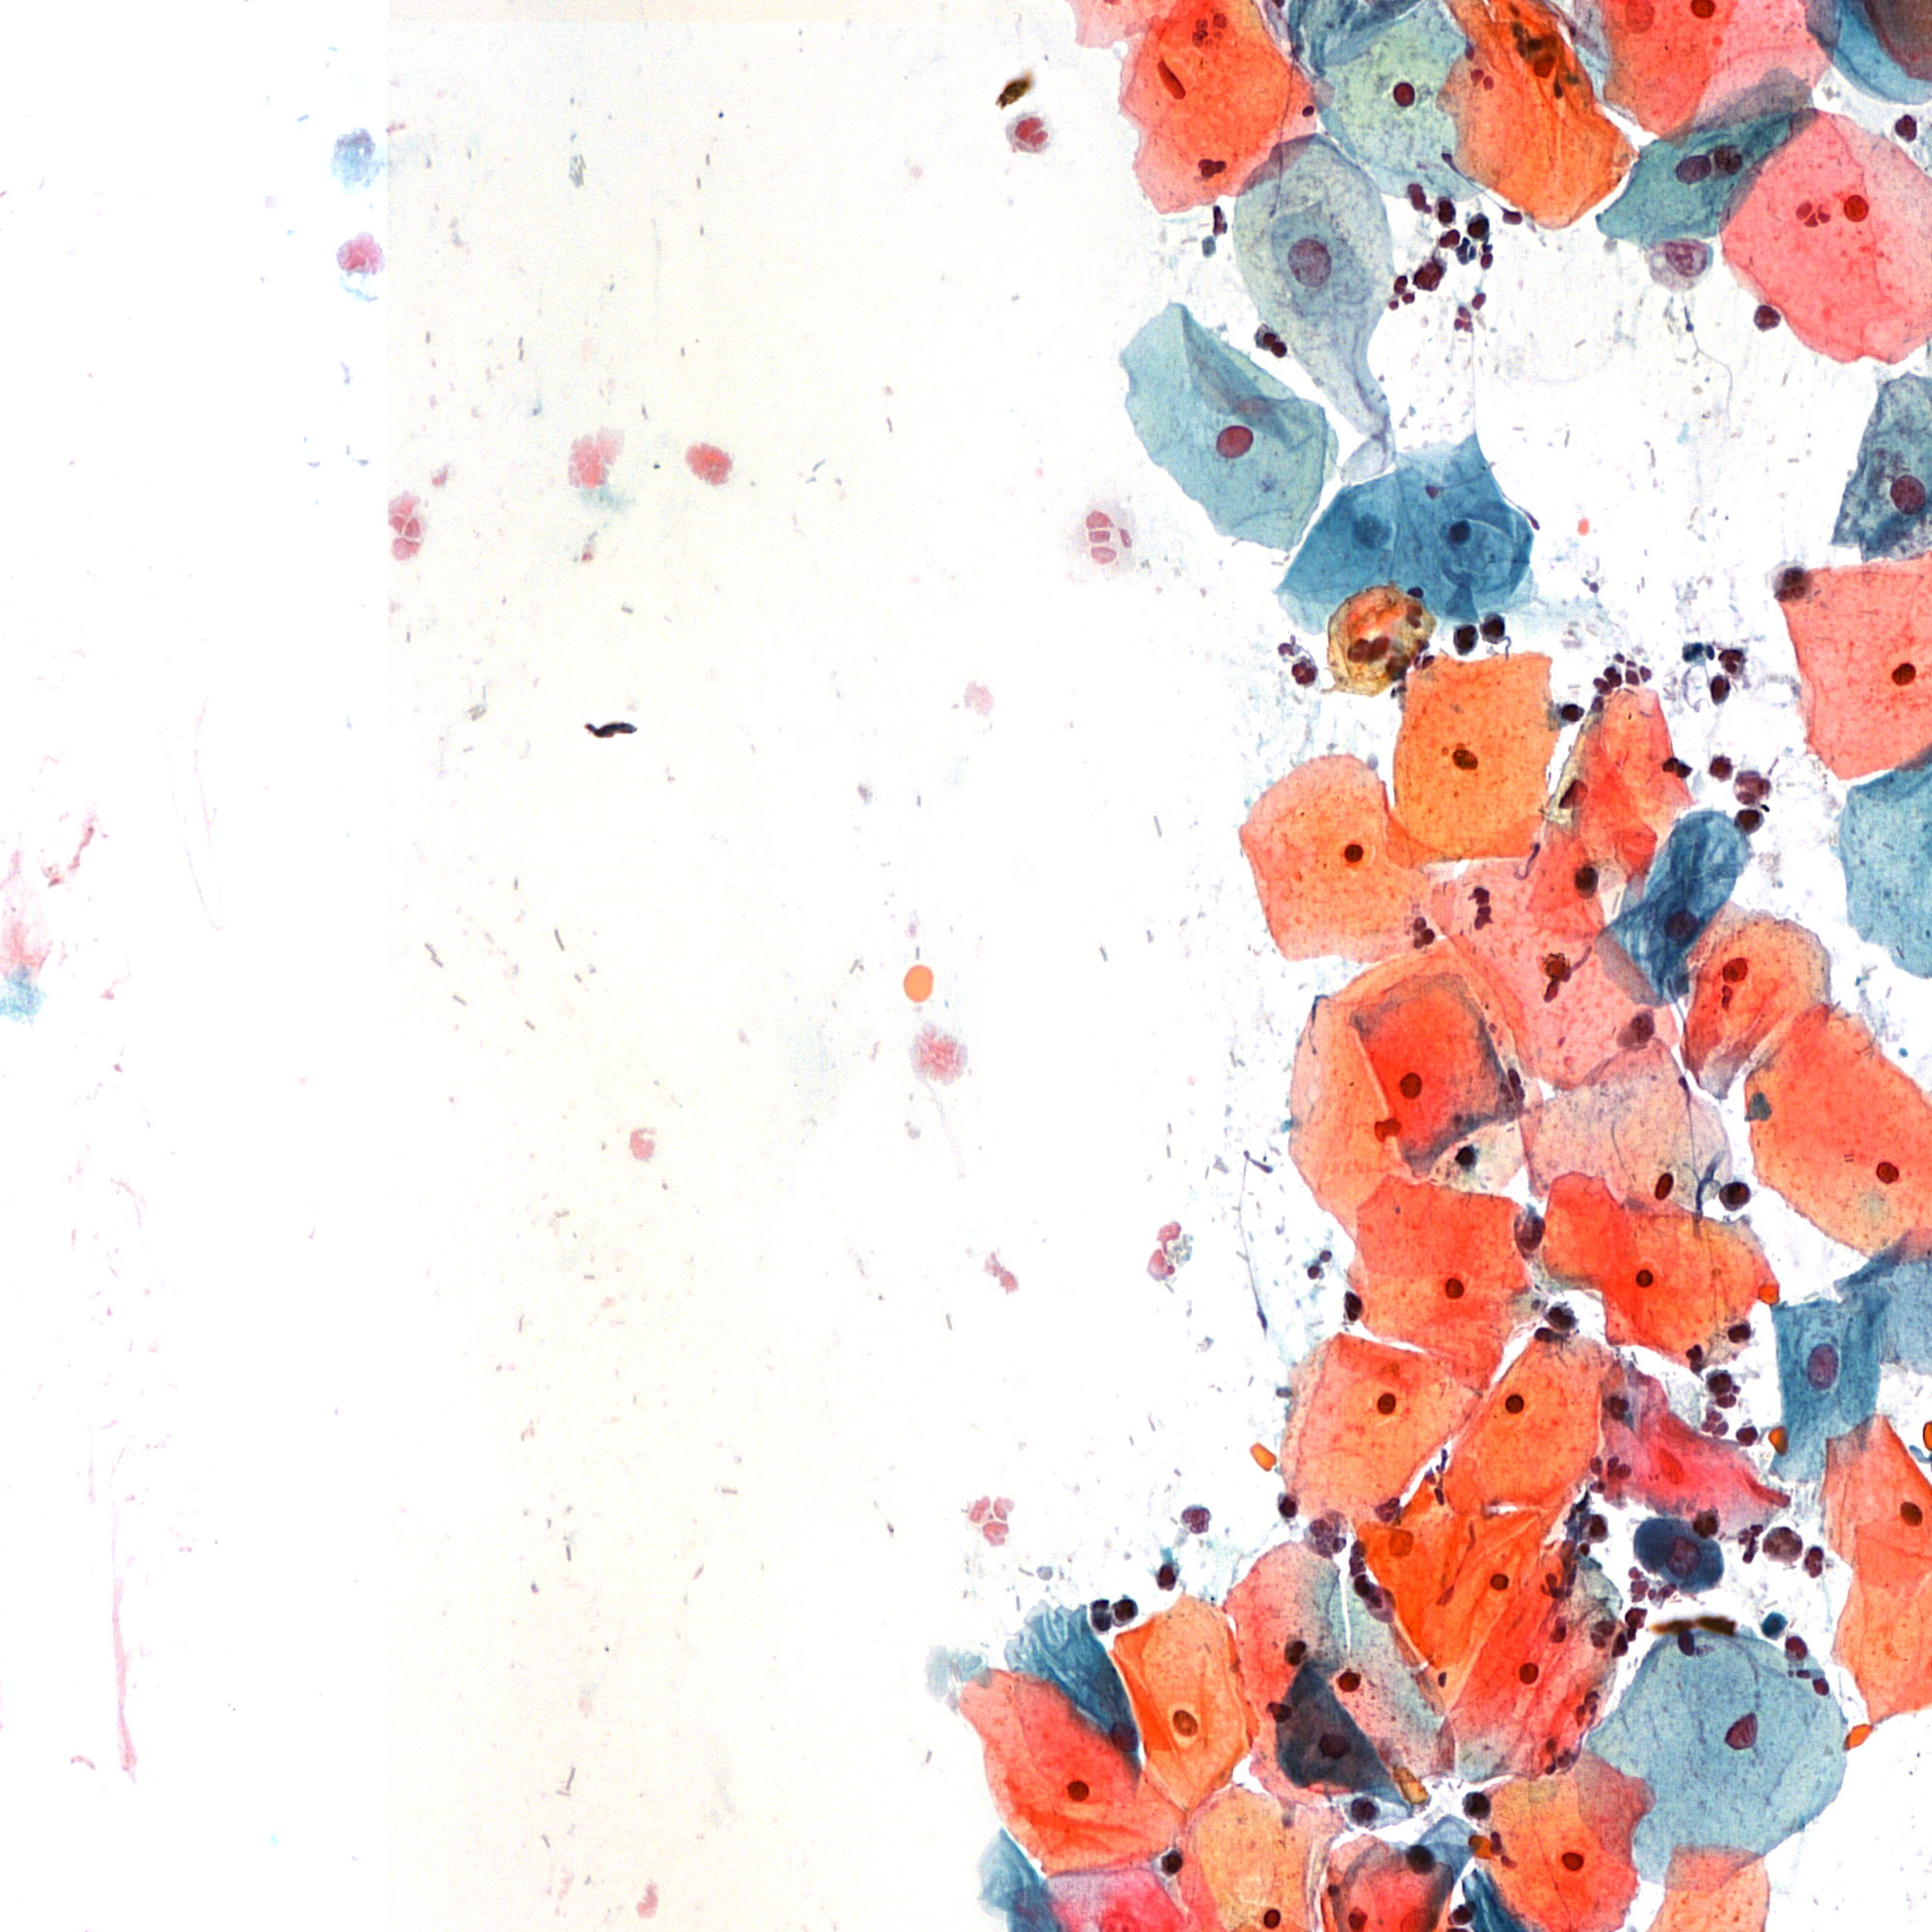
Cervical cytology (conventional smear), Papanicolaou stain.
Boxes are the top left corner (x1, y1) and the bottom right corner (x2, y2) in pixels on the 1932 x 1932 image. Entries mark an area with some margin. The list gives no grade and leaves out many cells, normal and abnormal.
- x1=1749, y1=288, x2=1932, y2=647: normal cells (NILM)
- x1=1516, y1=726, x2=1840, y2=1093: normal cells (NILM)
- x1=929, y1=1525, x2=1225, y2=1834: normal cells (NILM)